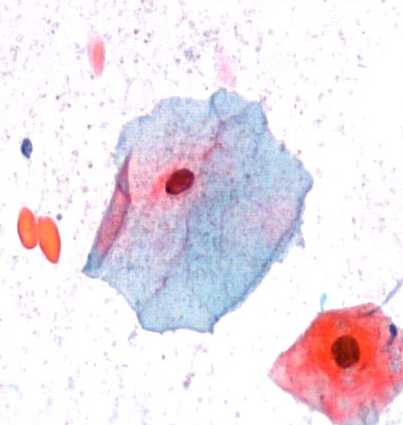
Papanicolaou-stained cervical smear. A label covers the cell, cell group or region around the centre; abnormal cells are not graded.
{"screening_result": "normal cells (NILM)"}